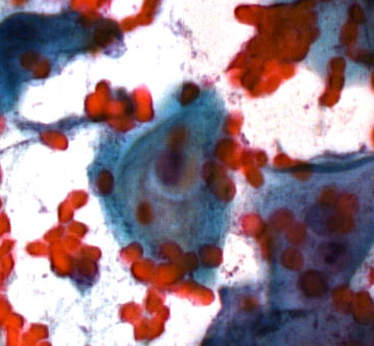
Digitized Pap smear, conventional preparation.
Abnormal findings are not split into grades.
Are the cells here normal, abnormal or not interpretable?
Seen here: negative for intraepithelial lesion or malignancy (NILM).